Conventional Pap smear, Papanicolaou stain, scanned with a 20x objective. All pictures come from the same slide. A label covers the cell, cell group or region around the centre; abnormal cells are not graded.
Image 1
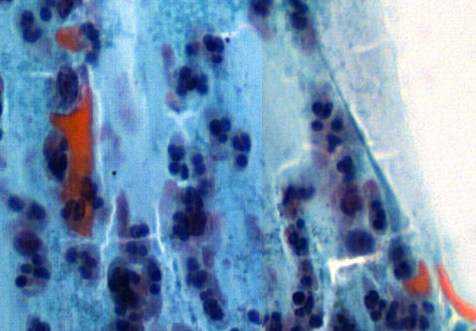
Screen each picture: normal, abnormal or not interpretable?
Seen here: not interpretable.
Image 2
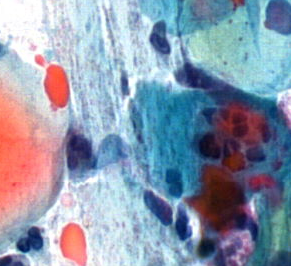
Seen here: negative for intraepithelial lesion or malignancy (NILM).
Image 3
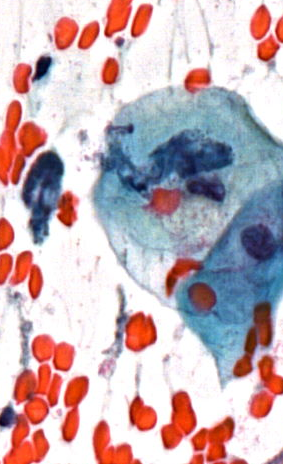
Negative for intraepithelial lesion or malignancy (NILM).